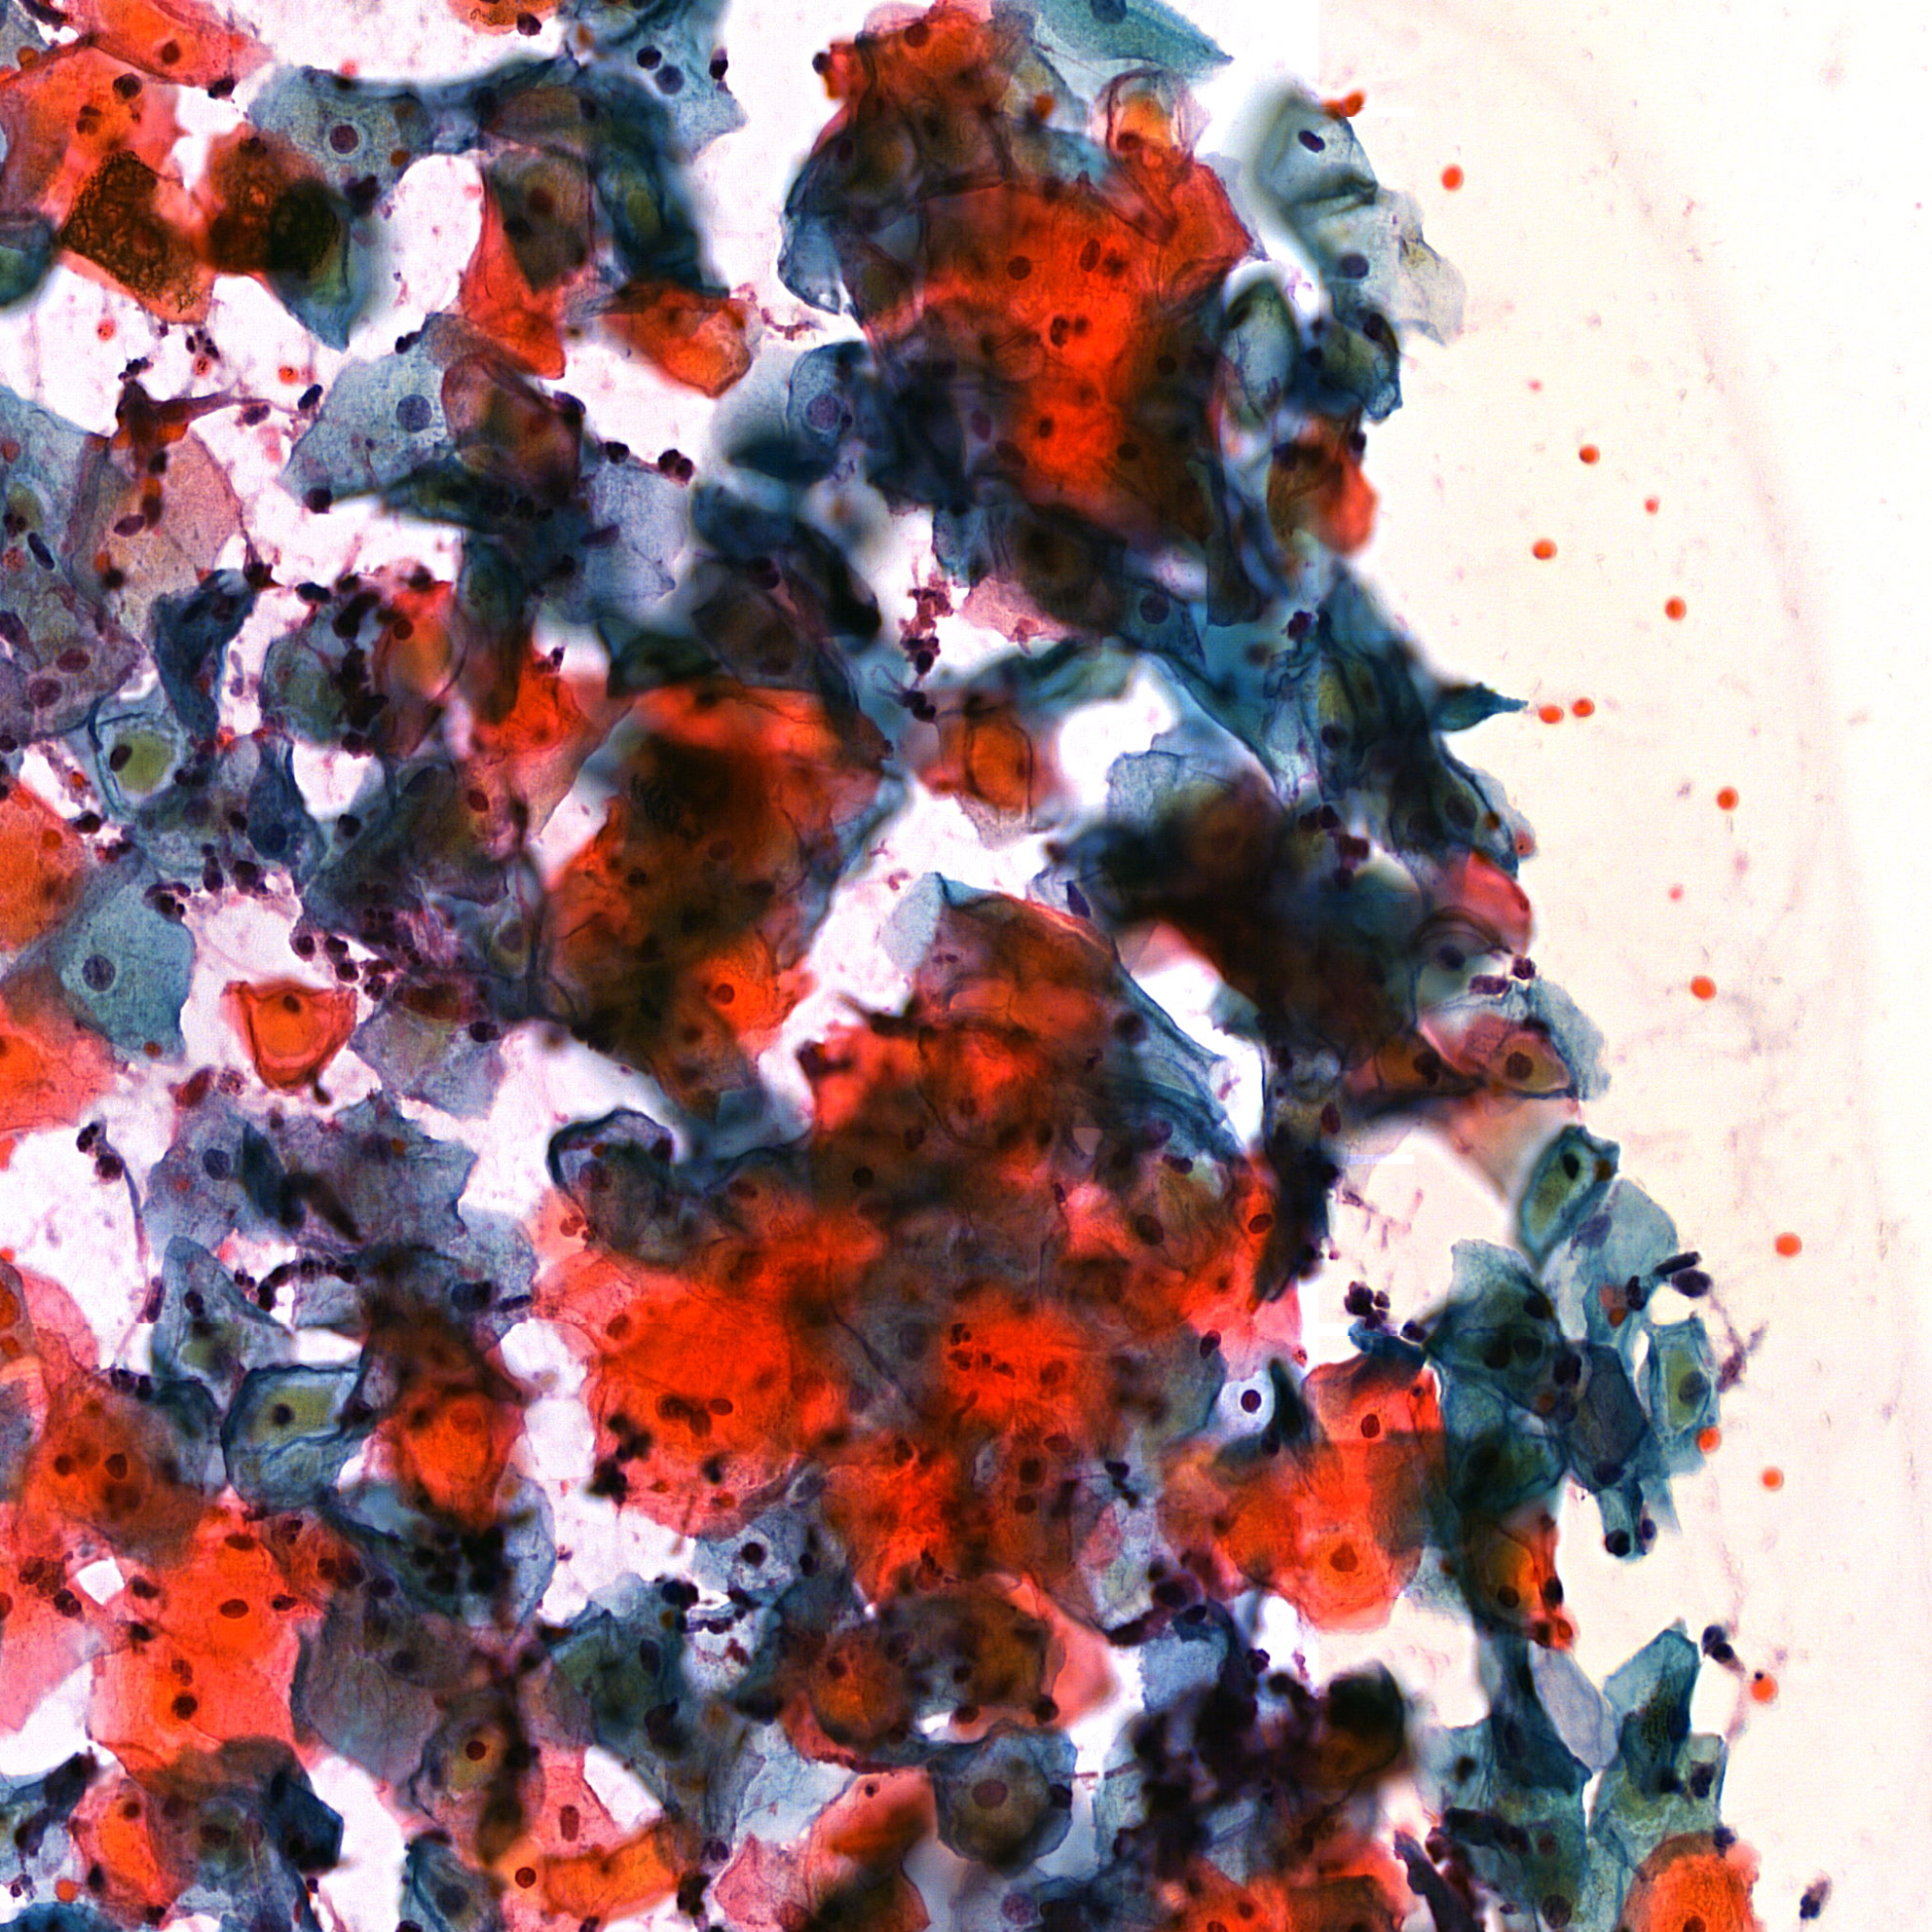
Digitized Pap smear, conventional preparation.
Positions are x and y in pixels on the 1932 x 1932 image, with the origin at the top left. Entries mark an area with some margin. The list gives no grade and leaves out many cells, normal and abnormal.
Normal, NILM: x=520, y=16; x=1146, y=36; x=944, y=64; x=1333, y=186; x=1324, y=437; x=357, y=448; x=797, y=461; x=94, y=489; x=401, y=632; x=1310, y=667; x=732, y=984; x=1694, y=1892